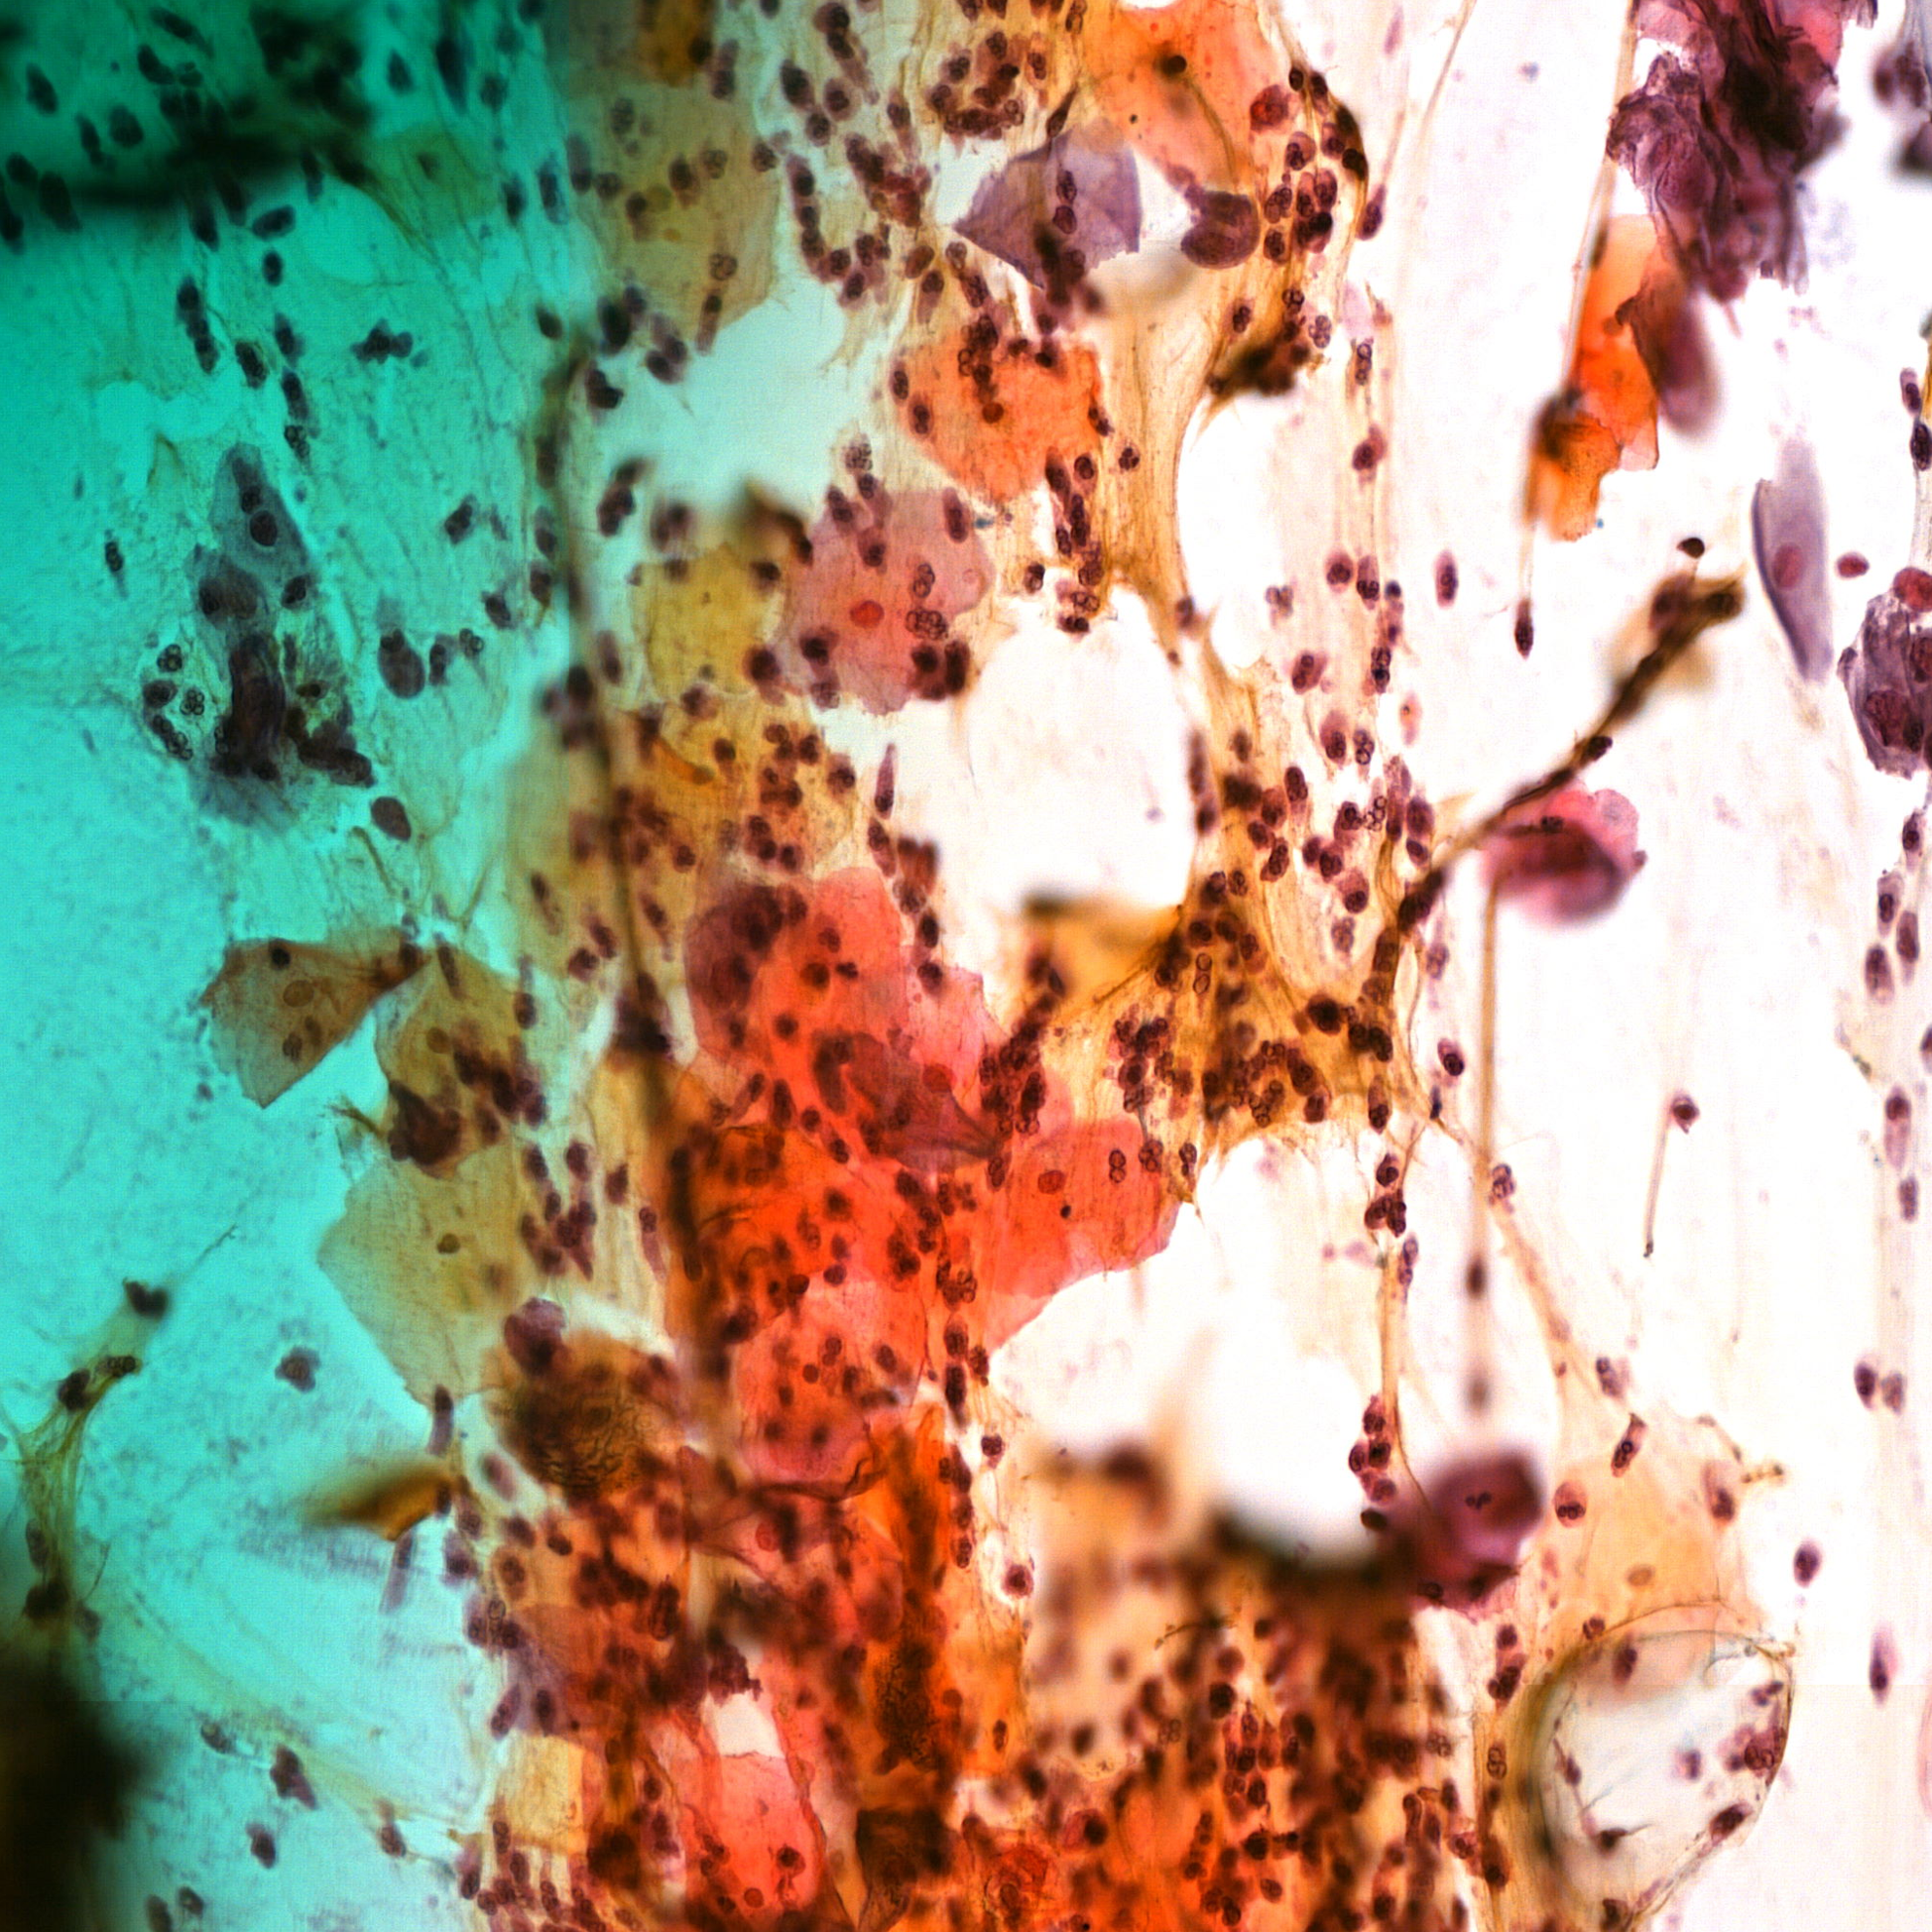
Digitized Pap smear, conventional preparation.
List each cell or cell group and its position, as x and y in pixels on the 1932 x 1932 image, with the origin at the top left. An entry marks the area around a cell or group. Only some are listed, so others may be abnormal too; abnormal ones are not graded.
Abnormal epithelial cells: x=1897, y=696
Negative for intraepithelial lesion or malignancy (NILM): x=1863, y=11; x=51, y=44; x=1056, y=204; x=1820, y=547; x=857, y=650